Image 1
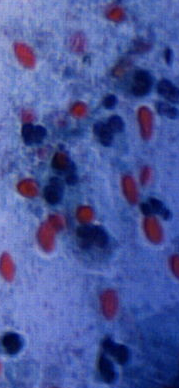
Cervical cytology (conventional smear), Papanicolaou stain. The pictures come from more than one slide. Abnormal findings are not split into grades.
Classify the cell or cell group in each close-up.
Read as not interpretable.
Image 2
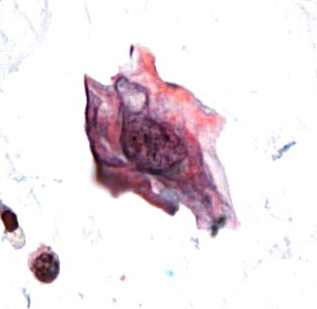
Read as epithelial cell abnormality.
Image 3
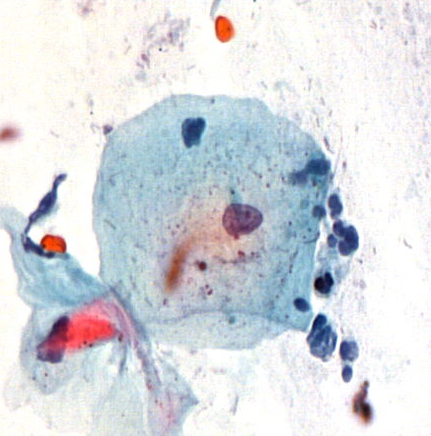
Normal cells (NILM).